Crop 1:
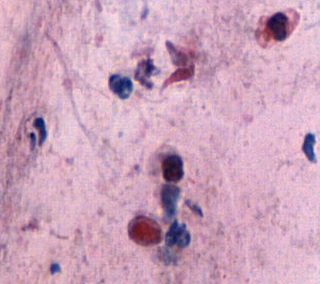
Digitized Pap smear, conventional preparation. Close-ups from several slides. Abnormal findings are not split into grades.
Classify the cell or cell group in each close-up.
Seen here: not suitable for evaluation.
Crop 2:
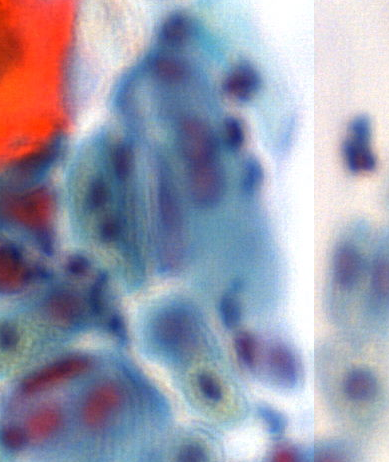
Seen here: not suitable for evaluation.
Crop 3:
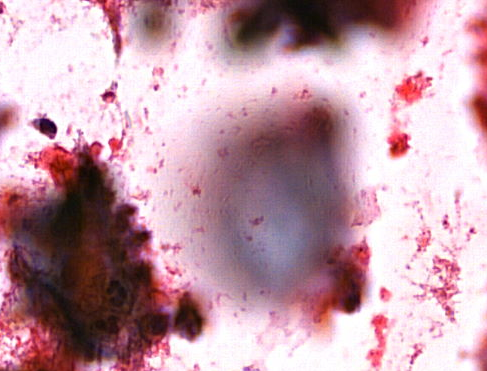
Seen here: not suitable for evaluation.
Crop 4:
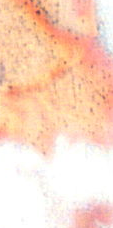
Read as not suitable for evaluation.